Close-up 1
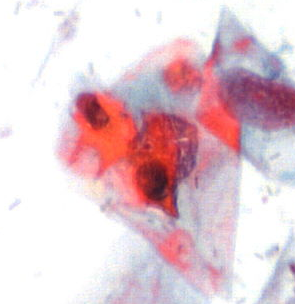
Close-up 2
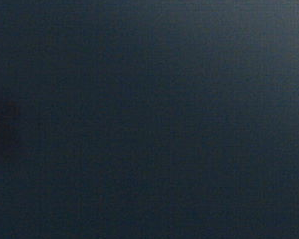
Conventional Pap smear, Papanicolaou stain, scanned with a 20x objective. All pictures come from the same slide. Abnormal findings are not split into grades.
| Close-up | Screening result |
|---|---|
| 1 | abnormal cells (epithelial cell abnormality) |
| 2 | not suitable for evaluation |